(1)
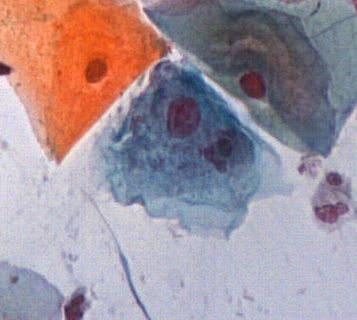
Conventional Pap smear, Papanicolaou stain, scanned with a 20x objective.
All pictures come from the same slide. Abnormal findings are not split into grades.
Seen here: normal cells (NILM).
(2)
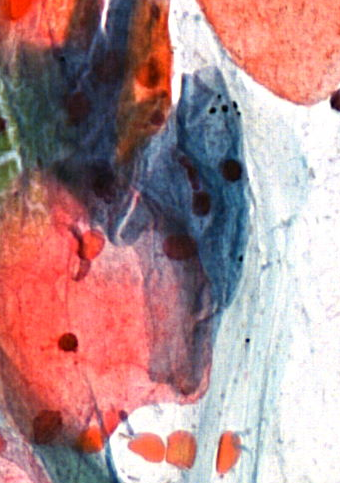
Seen here: normal cells (NILM).
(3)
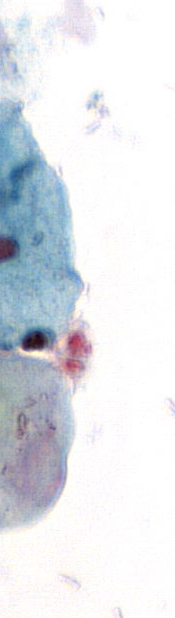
Not suitable for evaluation.
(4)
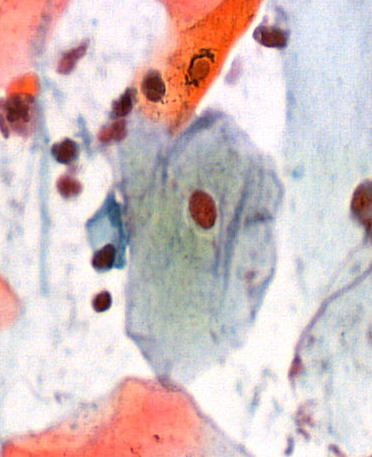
Normal cells (NILM).